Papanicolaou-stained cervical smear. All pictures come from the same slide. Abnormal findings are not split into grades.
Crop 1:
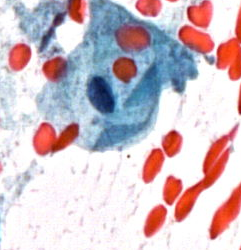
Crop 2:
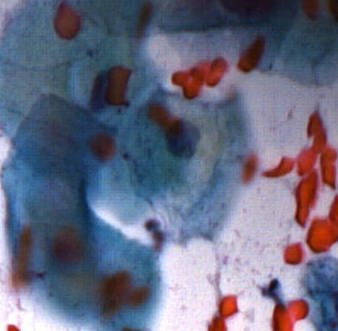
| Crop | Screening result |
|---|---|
| 1 | negative for intraepithelial lesion or malignancy (NILM) |
| 2 | negative for intraepithelial lesion or malignancy (NILM) |